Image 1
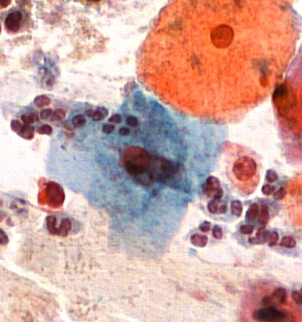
Digitized Pap smear, conventional preparation.
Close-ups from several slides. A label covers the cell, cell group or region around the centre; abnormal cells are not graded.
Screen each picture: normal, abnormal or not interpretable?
Normal, NILM.
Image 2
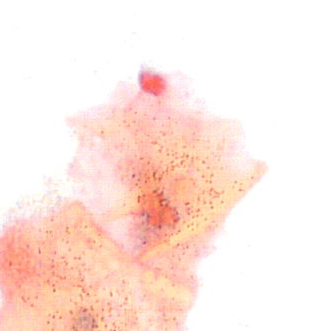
Interpretation: not suitable for evaluation.
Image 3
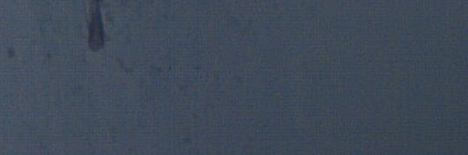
Read as not suitable for evaluation.
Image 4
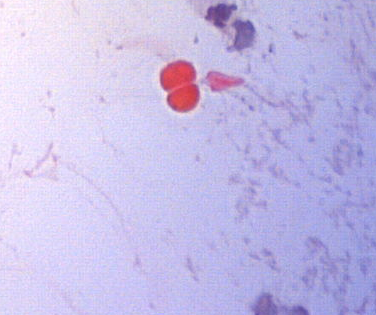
Read as not suitable for evaluation.
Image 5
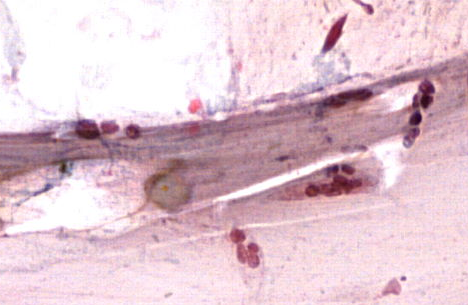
Read as not suitable for evaluation.
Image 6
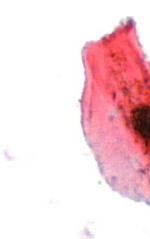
Not suitable for evaluation.